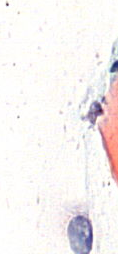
Papanicolaou-stained cervical smear.
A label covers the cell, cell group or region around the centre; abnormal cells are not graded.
Screening result: unsuitable for assessment